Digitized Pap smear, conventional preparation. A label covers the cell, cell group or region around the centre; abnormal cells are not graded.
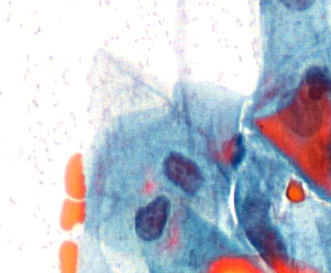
Screening result: abnormal cells (epithelial cell abnormality)